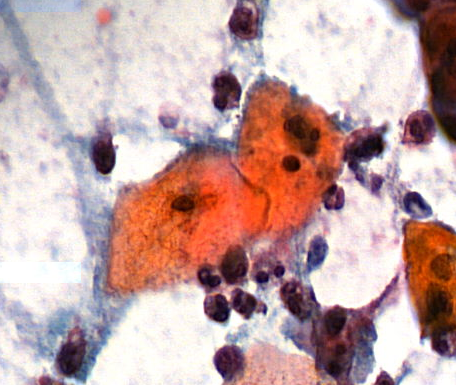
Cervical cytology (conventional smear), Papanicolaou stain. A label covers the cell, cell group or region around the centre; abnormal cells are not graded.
Read as normal cells (NILM).